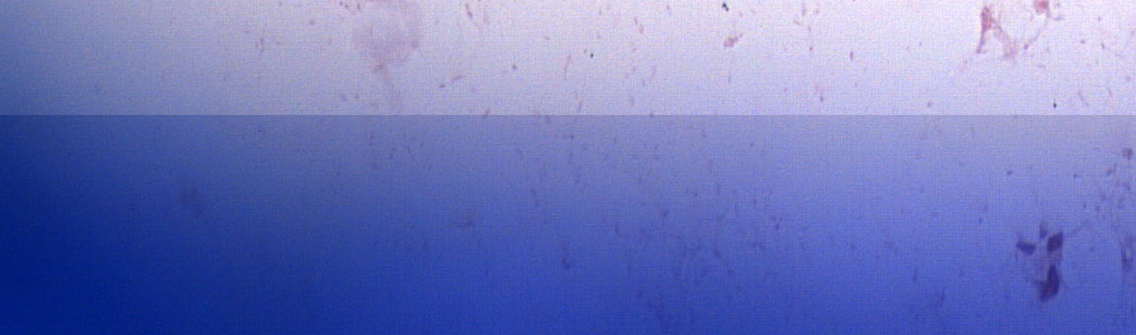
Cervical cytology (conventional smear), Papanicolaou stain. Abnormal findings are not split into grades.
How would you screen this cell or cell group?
Read as not suitable for evaluation.